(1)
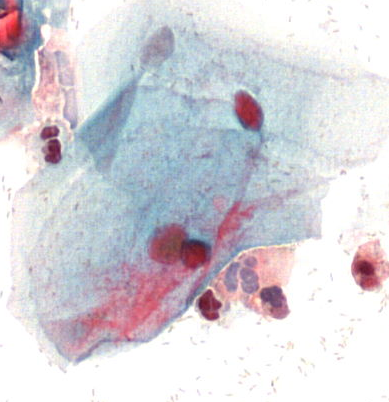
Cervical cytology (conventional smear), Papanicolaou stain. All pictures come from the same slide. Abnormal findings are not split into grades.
Negative for intraepithelial lesion or malignancy (NILM).
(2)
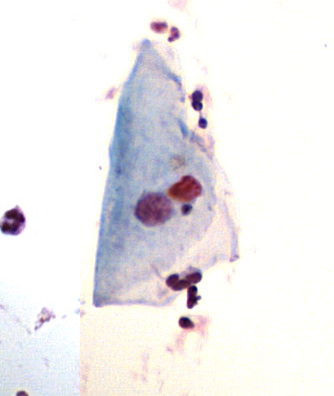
Interpretation: negative for intraepithelial lesion or malignancy (NILM).
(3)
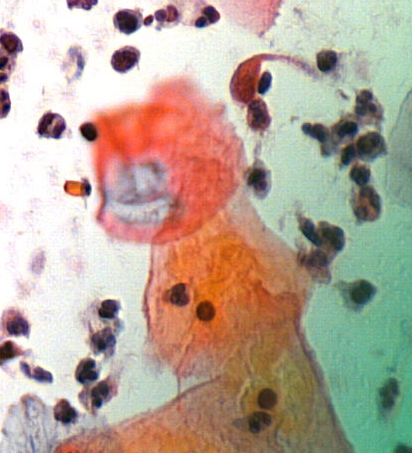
Classified as negative for intraepithelial lesion or malignancy (NILM).